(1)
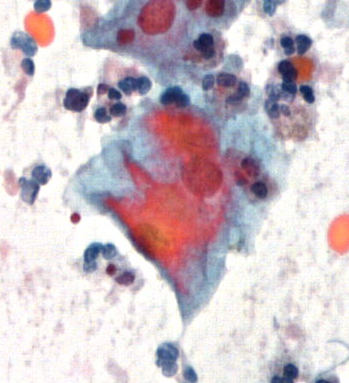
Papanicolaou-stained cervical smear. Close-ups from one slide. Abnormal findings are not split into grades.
Screening result: not suitable for evaluation
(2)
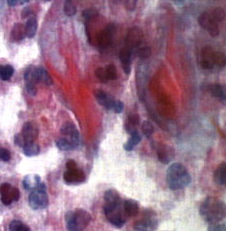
Screening result: not suitable for evaluation
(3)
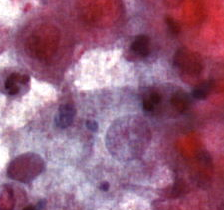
Screening result: not suitable for evaluation
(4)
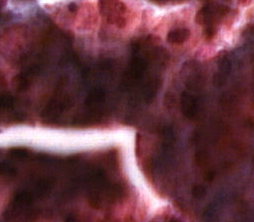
Screening result: not suitable for evaluation